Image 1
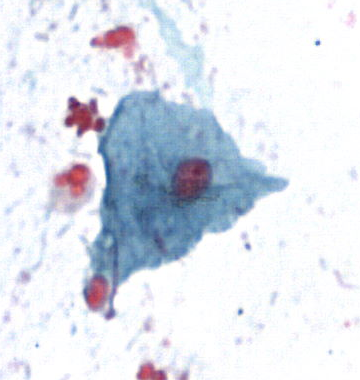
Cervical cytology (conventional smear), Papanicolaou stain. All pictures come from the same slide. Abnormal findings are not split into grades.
{"screening_result": "normal cells (NILM)"}
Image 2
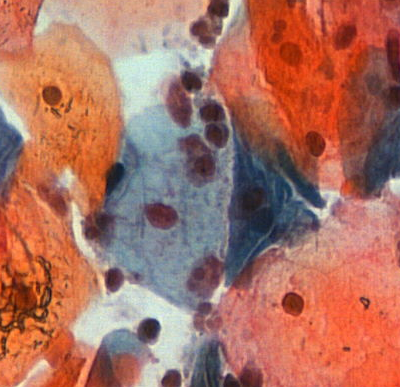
{"screening_result": "normal cells (NILM)"}
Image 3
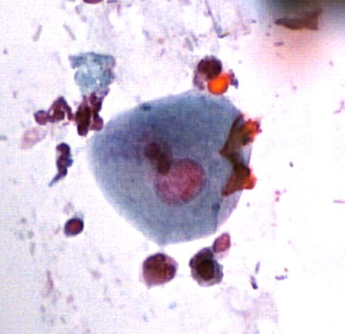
{"screening_result": "abnormal cells (epithelial cell abnormality)"}
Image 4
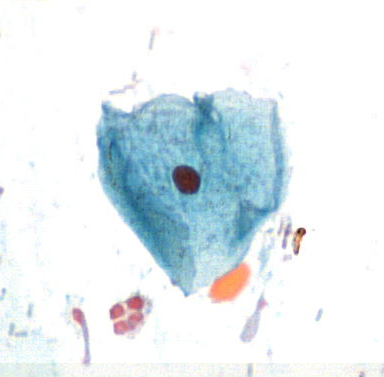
{"screening_result": "normal cells (NILM)"}
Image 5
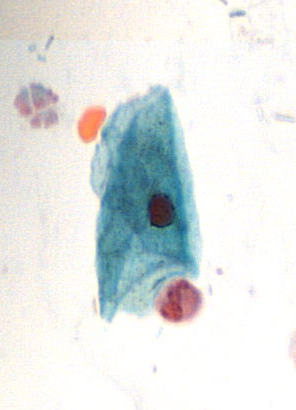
{"screening_result": "normal cells (NILM)"}